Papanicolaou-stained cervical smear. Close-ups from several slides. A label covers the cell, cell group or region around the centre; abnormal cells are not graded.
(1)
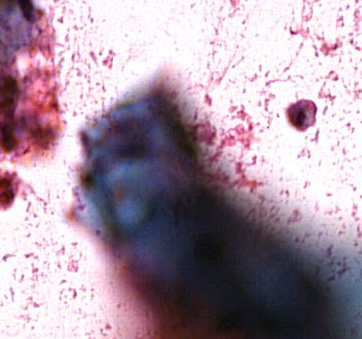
Read as unsuitable for assessment.
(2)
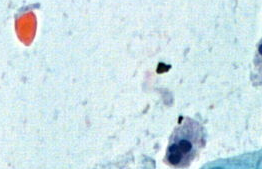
Read as abnormal cells (epithelial cell abnormality).
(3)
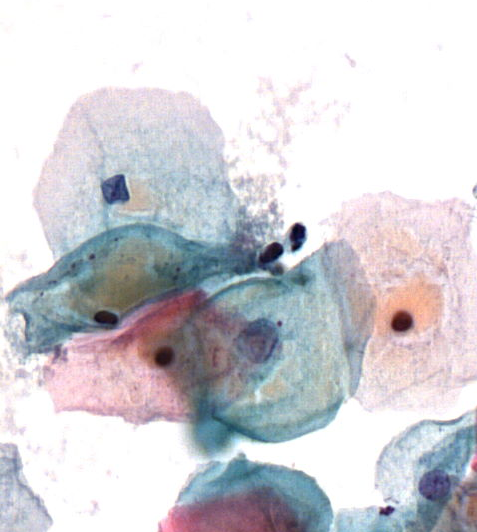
Interpretation: no epithelial abnormality (NILM).
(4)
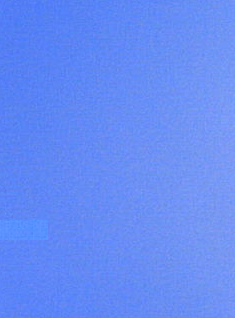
Classified as unsuitable for assessment.
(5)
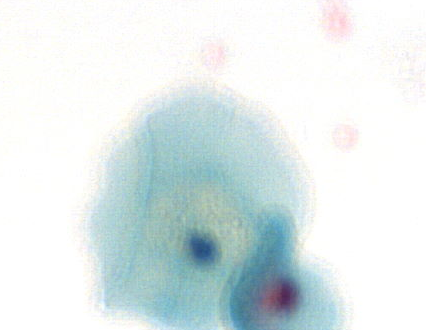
Seen here: unsuitable for assessment.